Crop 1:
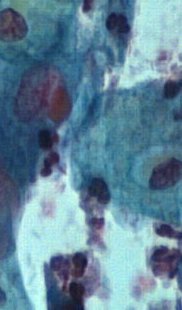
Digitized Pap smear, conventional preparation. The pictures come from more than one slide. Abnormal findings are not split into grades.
Screening result: no epithelial abnormality (NILM)
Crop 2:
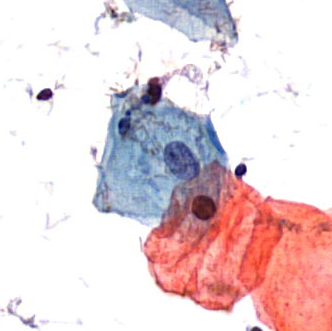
Screening result: no epithelial abnormality (NILM)
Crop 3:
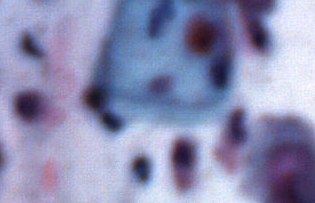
Screening result: not interpretable